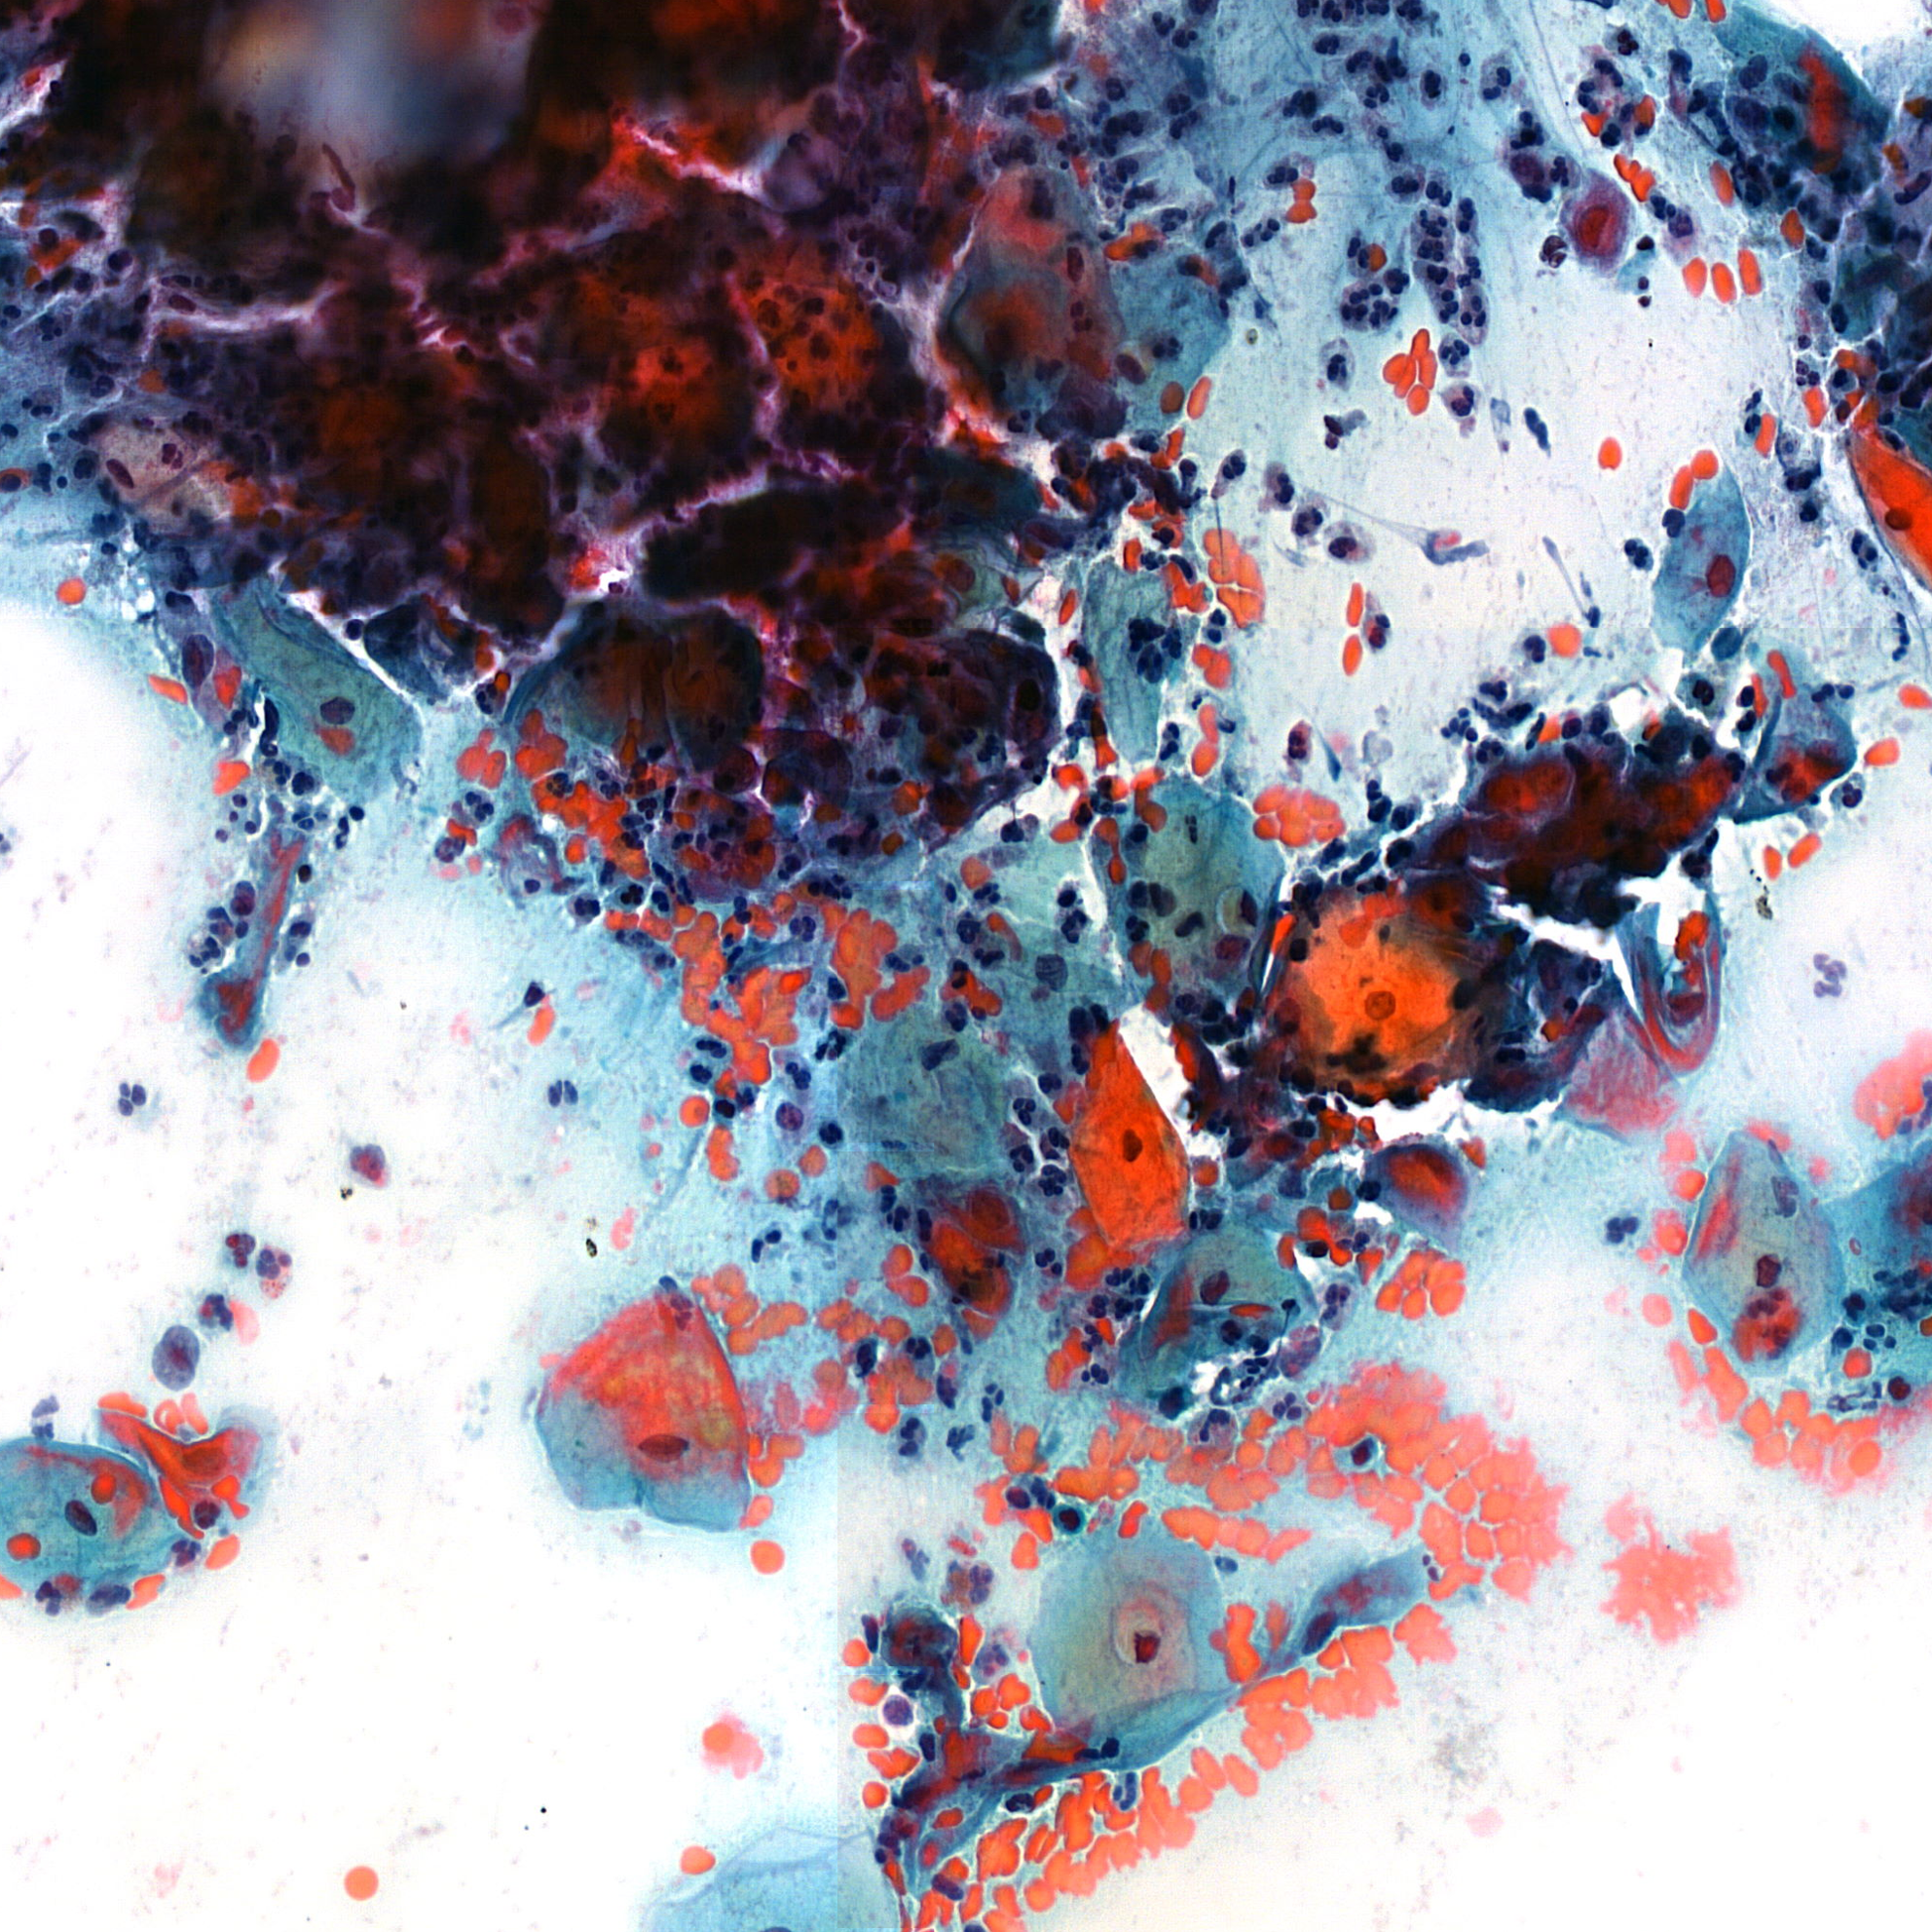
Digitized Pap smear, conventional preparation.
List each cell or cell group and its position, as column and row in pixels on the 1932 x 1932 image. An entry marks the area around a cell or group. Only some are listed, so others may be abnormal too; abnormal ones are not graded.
Epithelial cell abnormality: column 66, row 643
Negative for intraepithelial lesion or malignancy (NILM): column 1899, row 505; column 1714, row 558; column 1189, row 871; column 1006, row 893; column 1371, row 994; column 1122, row 1131; column 603, row 1462; column 725, row 1498; column 94, row 1521